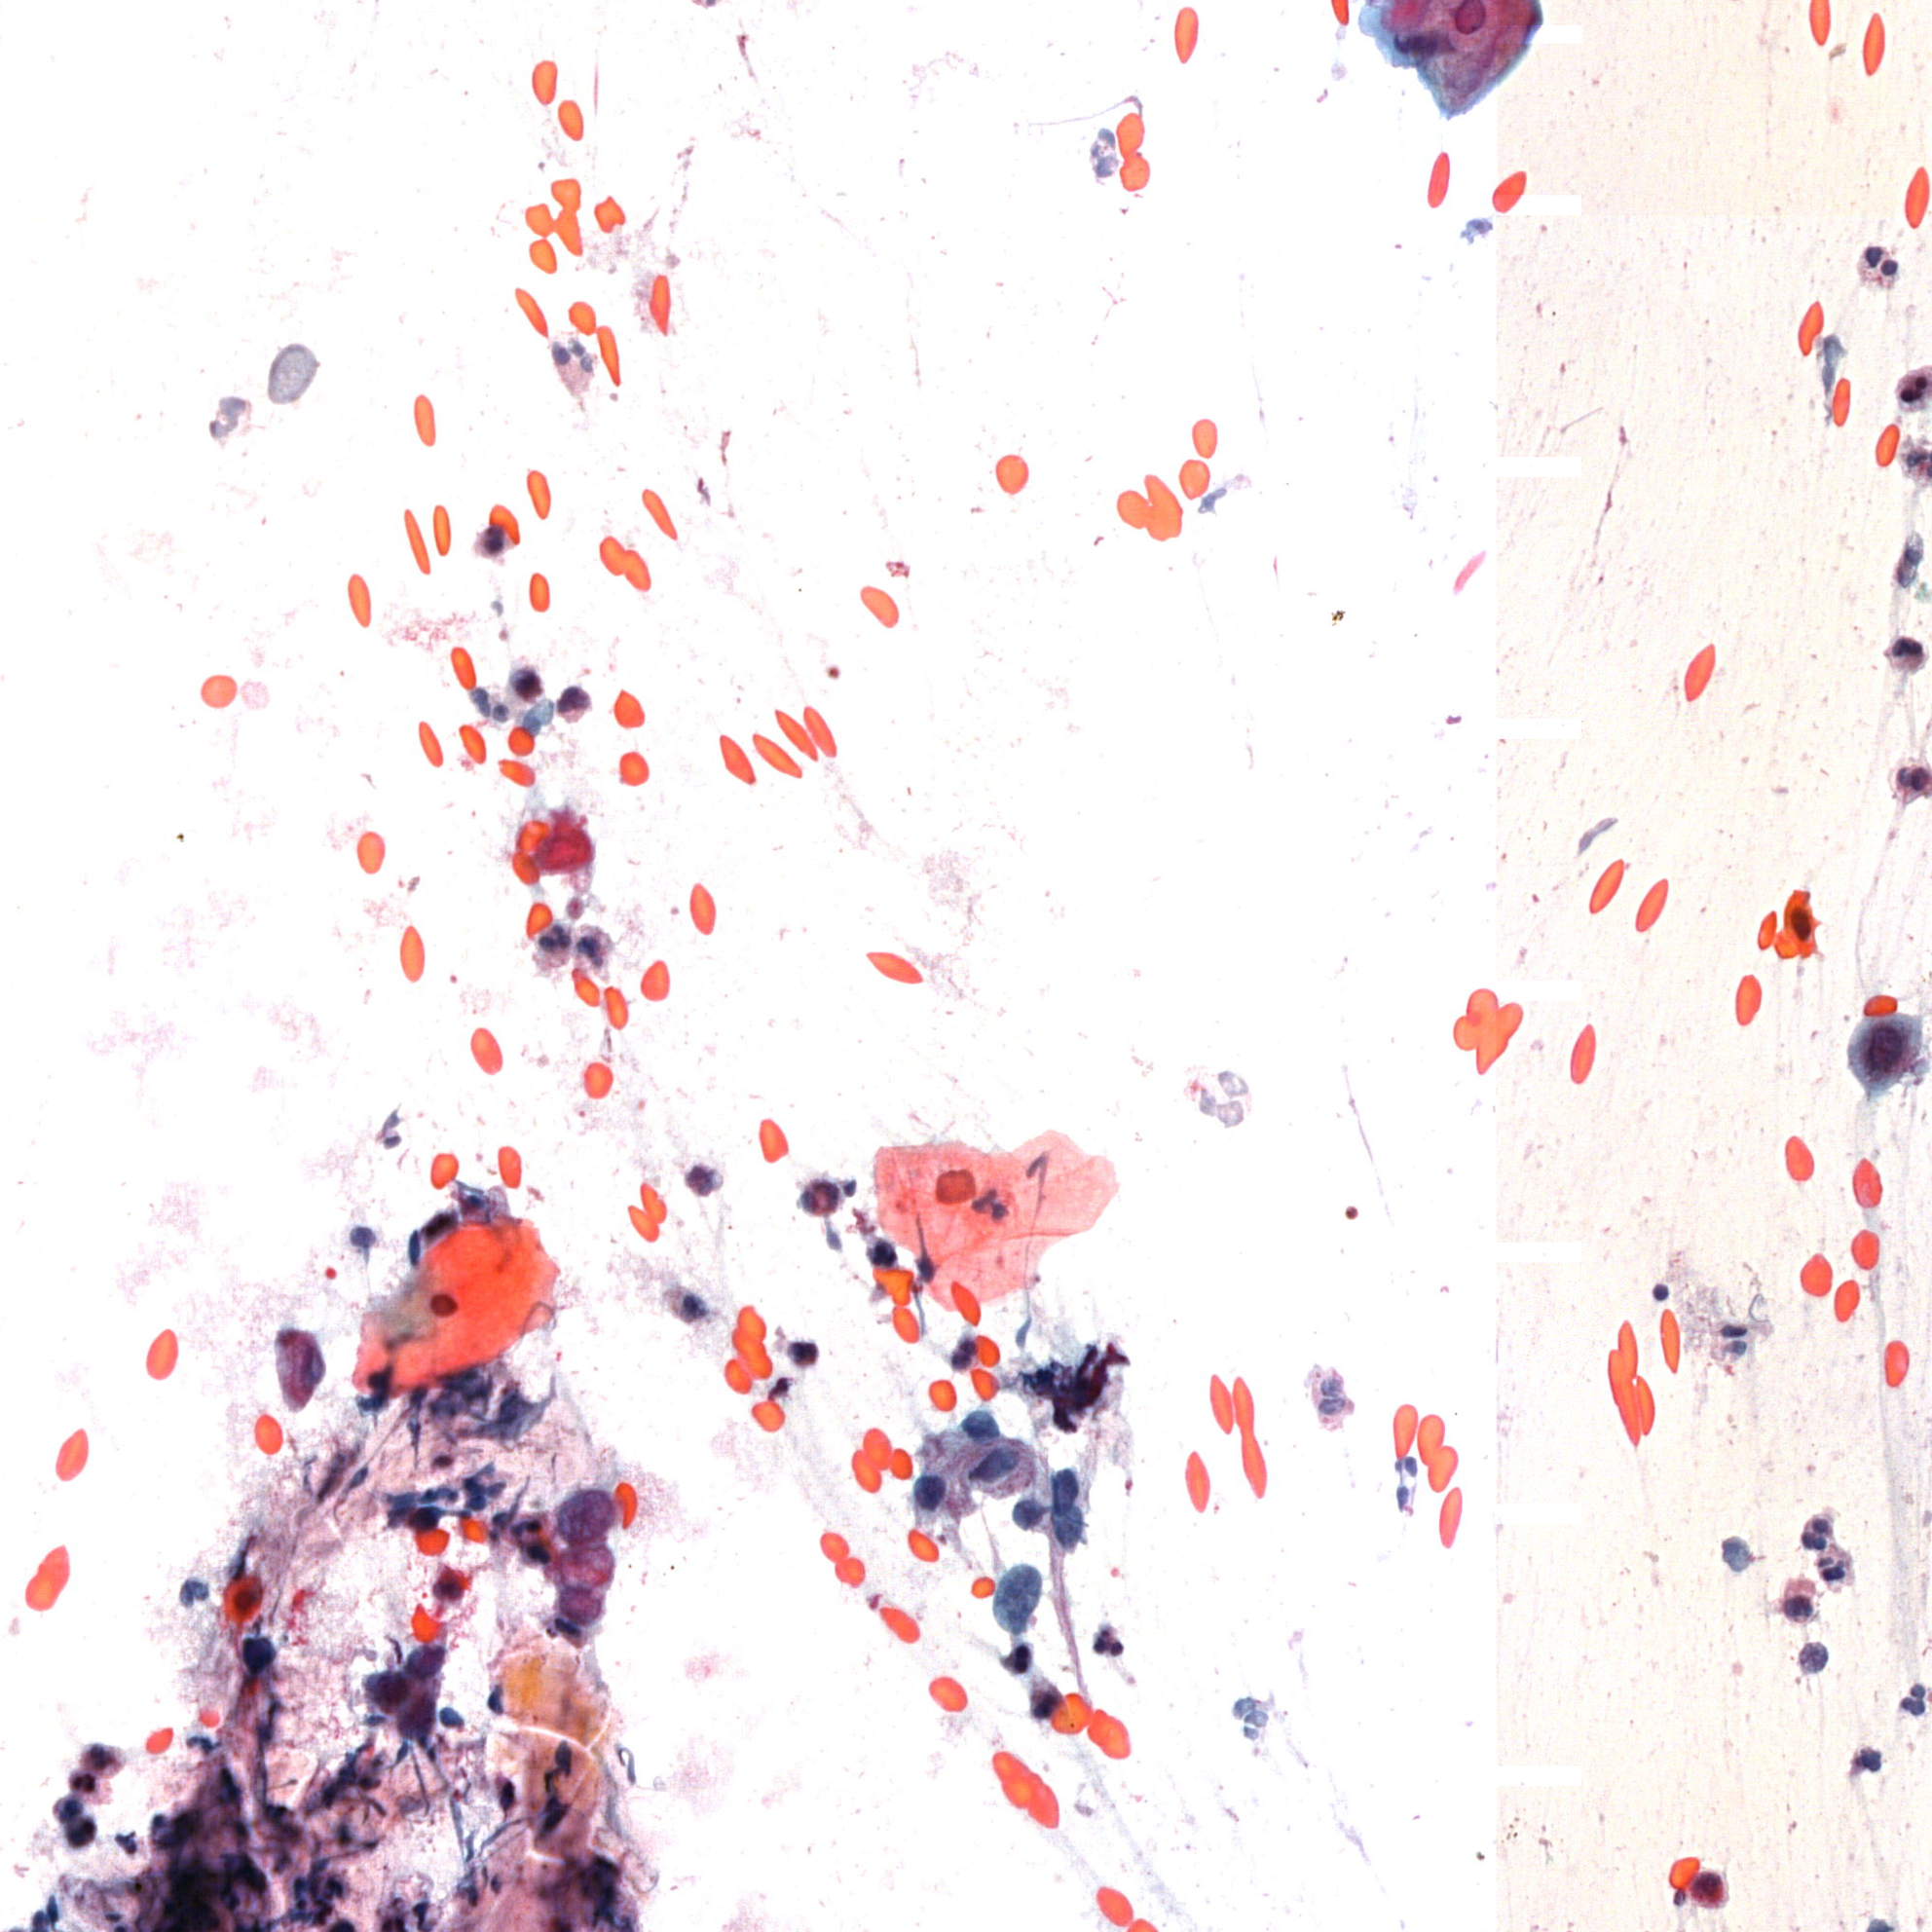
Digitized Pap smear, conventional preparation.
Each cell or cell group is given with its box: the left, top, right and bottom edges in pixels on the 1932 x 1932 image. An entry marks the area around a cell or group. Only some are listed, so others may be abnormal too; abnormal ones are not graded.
1. Epithelial cell abnormality: left=789, top=1040, right=1184, bottom=1400
2. Epithelial cell abnormality: left=832, top=1347, right=1089, bottom=1559
3. Epithelial cell abnormality: left=392, top=1516, right=702, bottom=1887